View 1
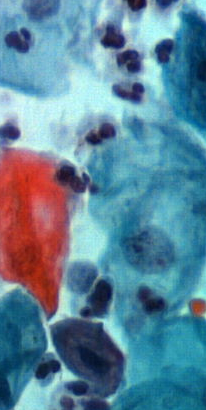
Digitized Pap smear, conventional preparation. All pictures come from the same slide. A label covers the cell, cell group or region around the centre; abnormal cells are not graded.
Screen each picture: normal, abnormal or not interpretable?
Abnormal epithelial cells.
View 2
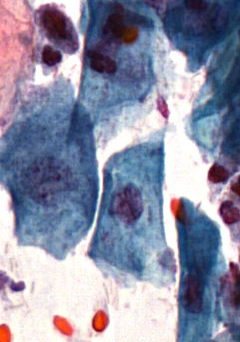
Abnormal epithelial cells.